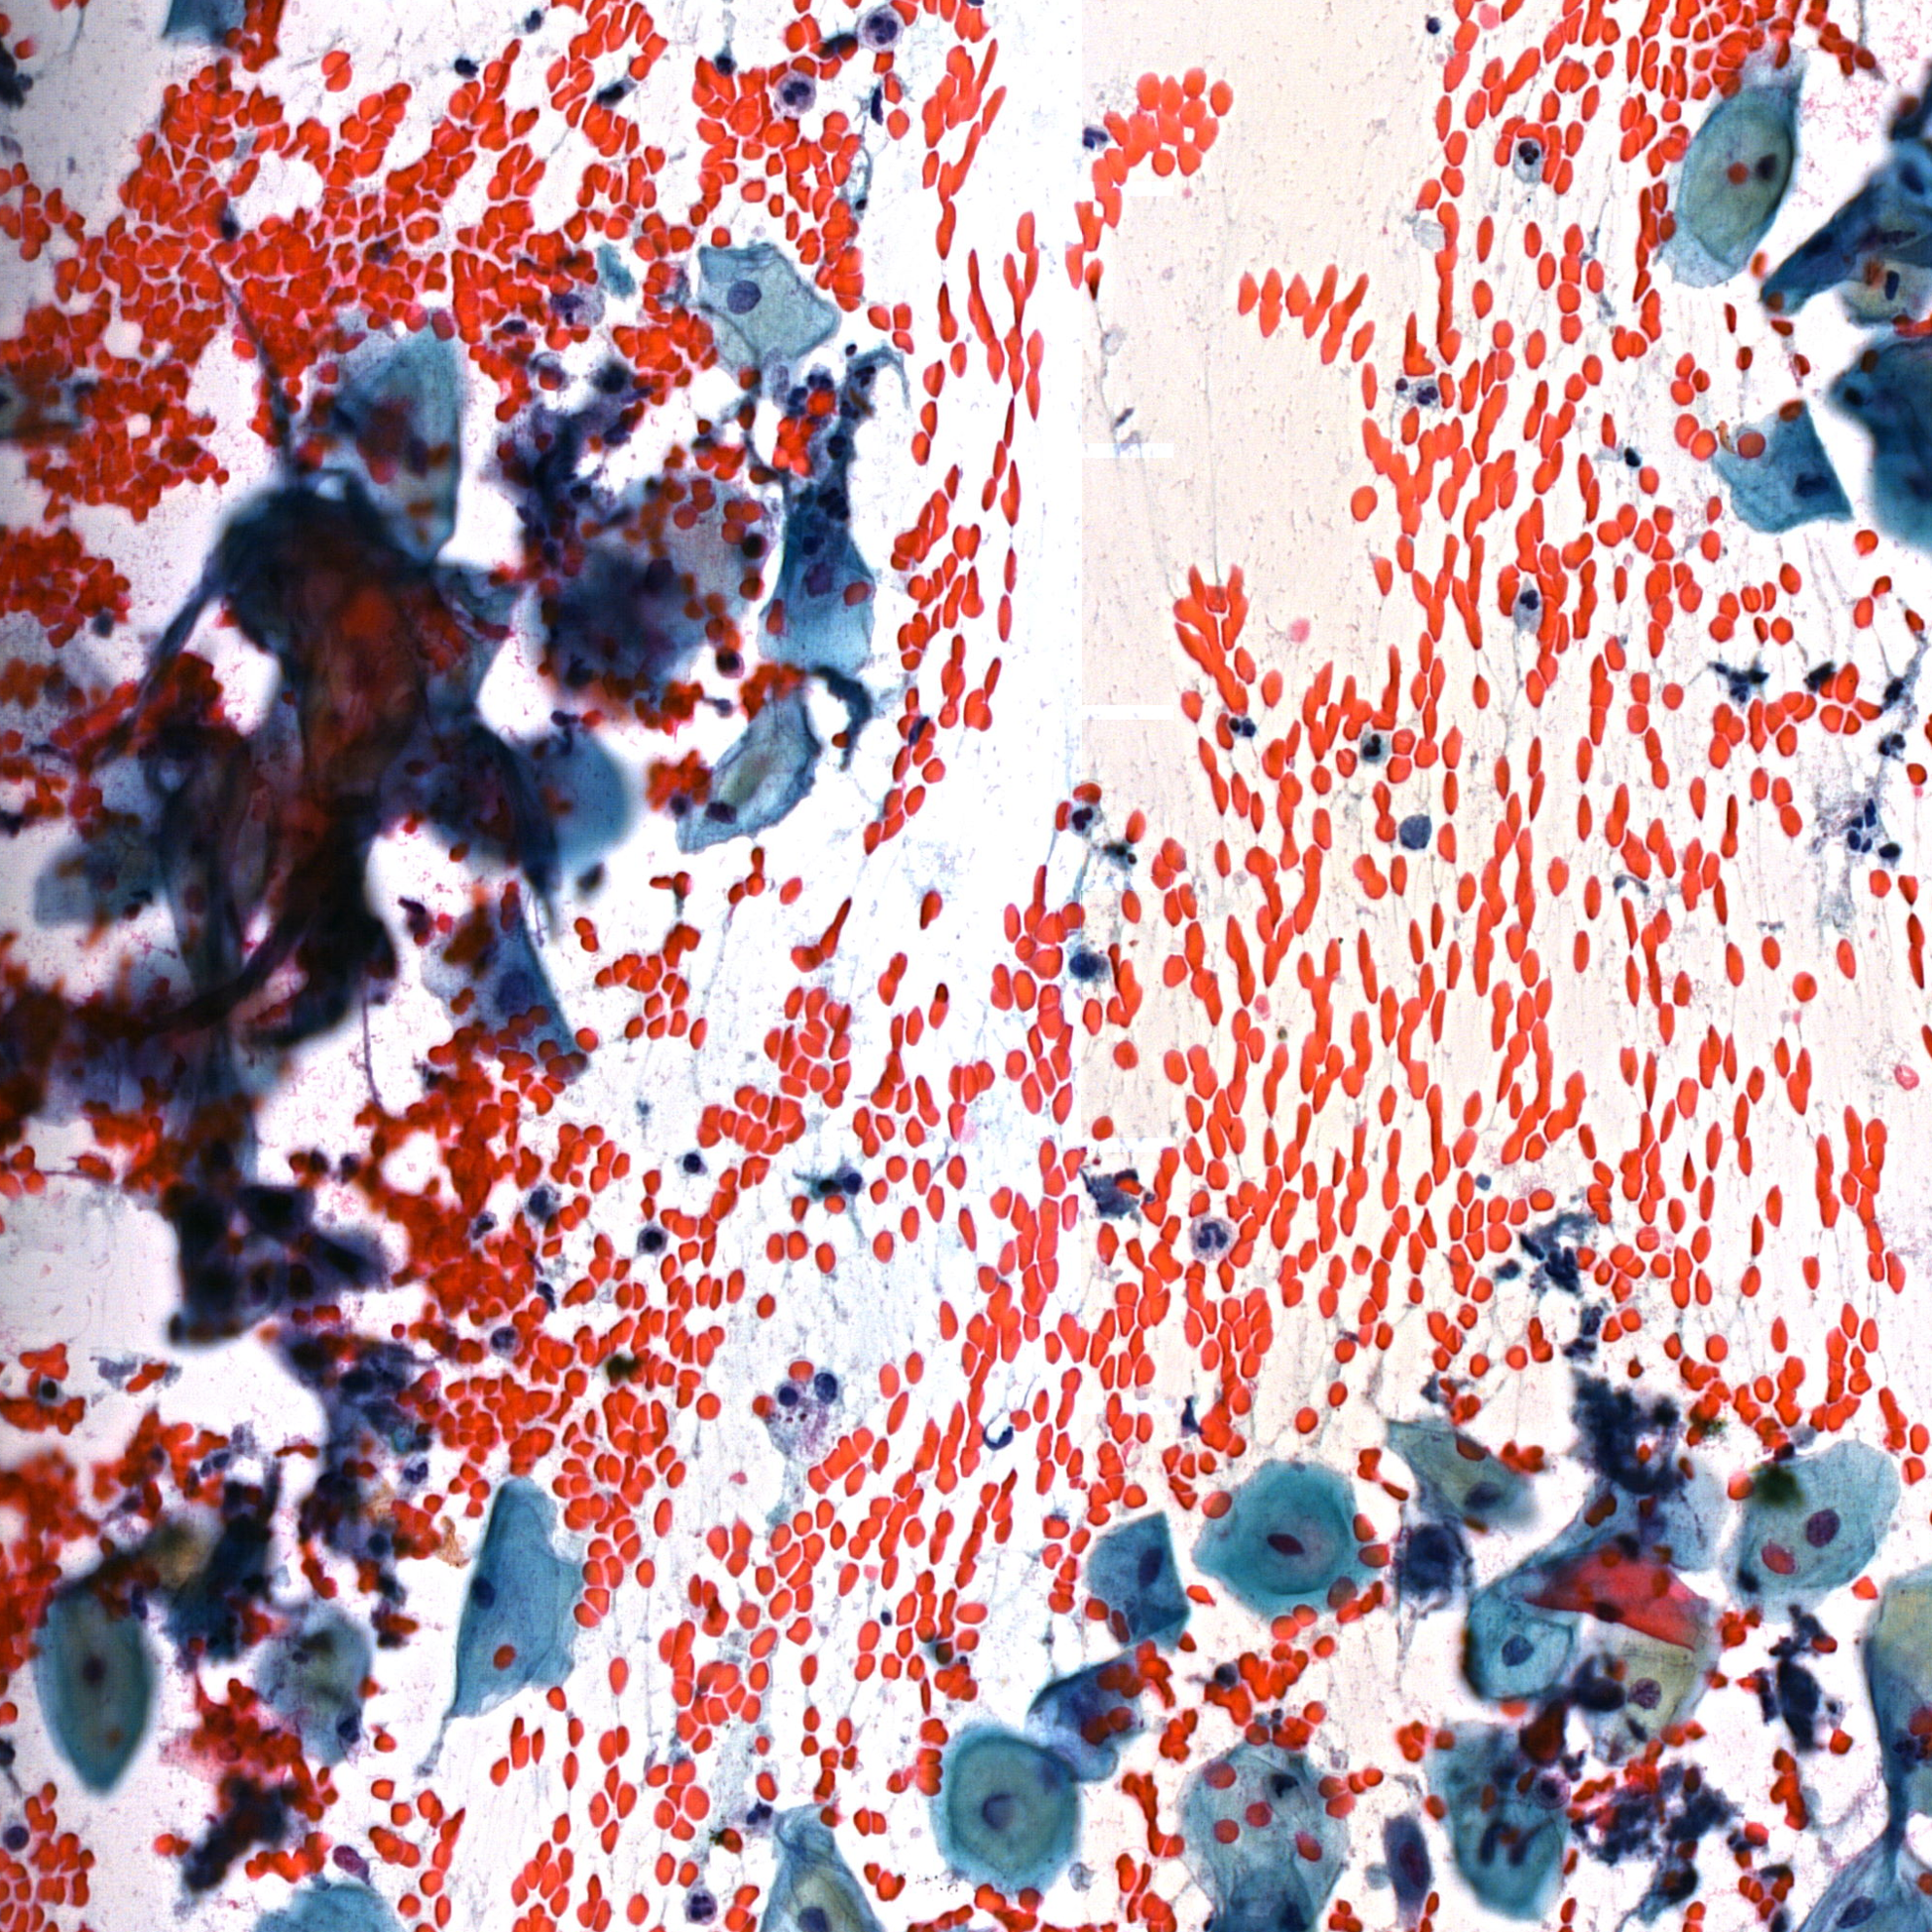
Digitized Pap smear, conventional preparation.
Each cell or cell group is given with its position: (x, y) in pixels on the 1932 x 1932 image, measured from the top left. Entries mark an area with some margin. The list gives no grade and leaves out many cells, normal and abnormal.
1. Normal cells (NILM): (799, 190)
2. Normal cells (NILM): (737, 322)
3. Normal cells (NILM): (1885, 444)
4. Normal cells (NILM): (1776, 480)
5. Normal cells (NILM): (821, 599)
6. Normal cells (NILM): (1791, 1534)
7. Normal cells (NILM): (1902, 1700)
8. Normal cells (NILM): (1034, 1758)
9. Normal cells (NILM): (1876, 1900)